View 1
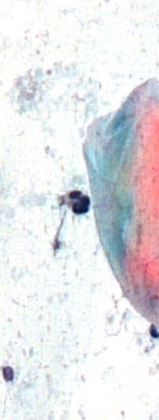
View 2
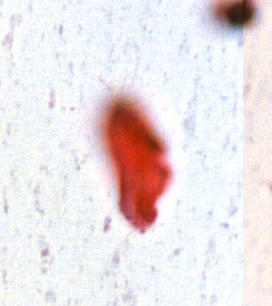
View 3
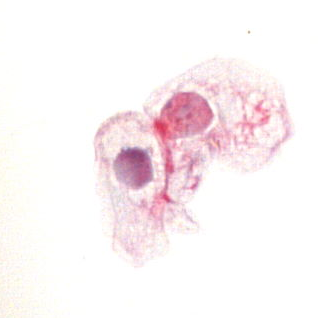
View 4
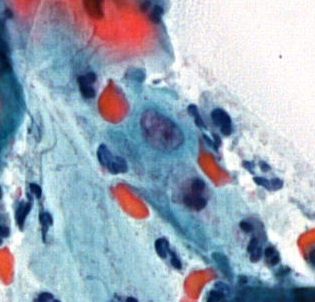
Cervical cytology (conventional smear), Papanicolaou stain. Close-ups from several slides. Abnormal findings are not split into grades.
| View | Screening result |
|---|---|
| 1 | unsuitable for assessment |
| 2 | unsuitable for assessment |
| 3 | unsuitable for assessment |
| 4 | negative for intraepithelial lesion or malignancy (NILM) |